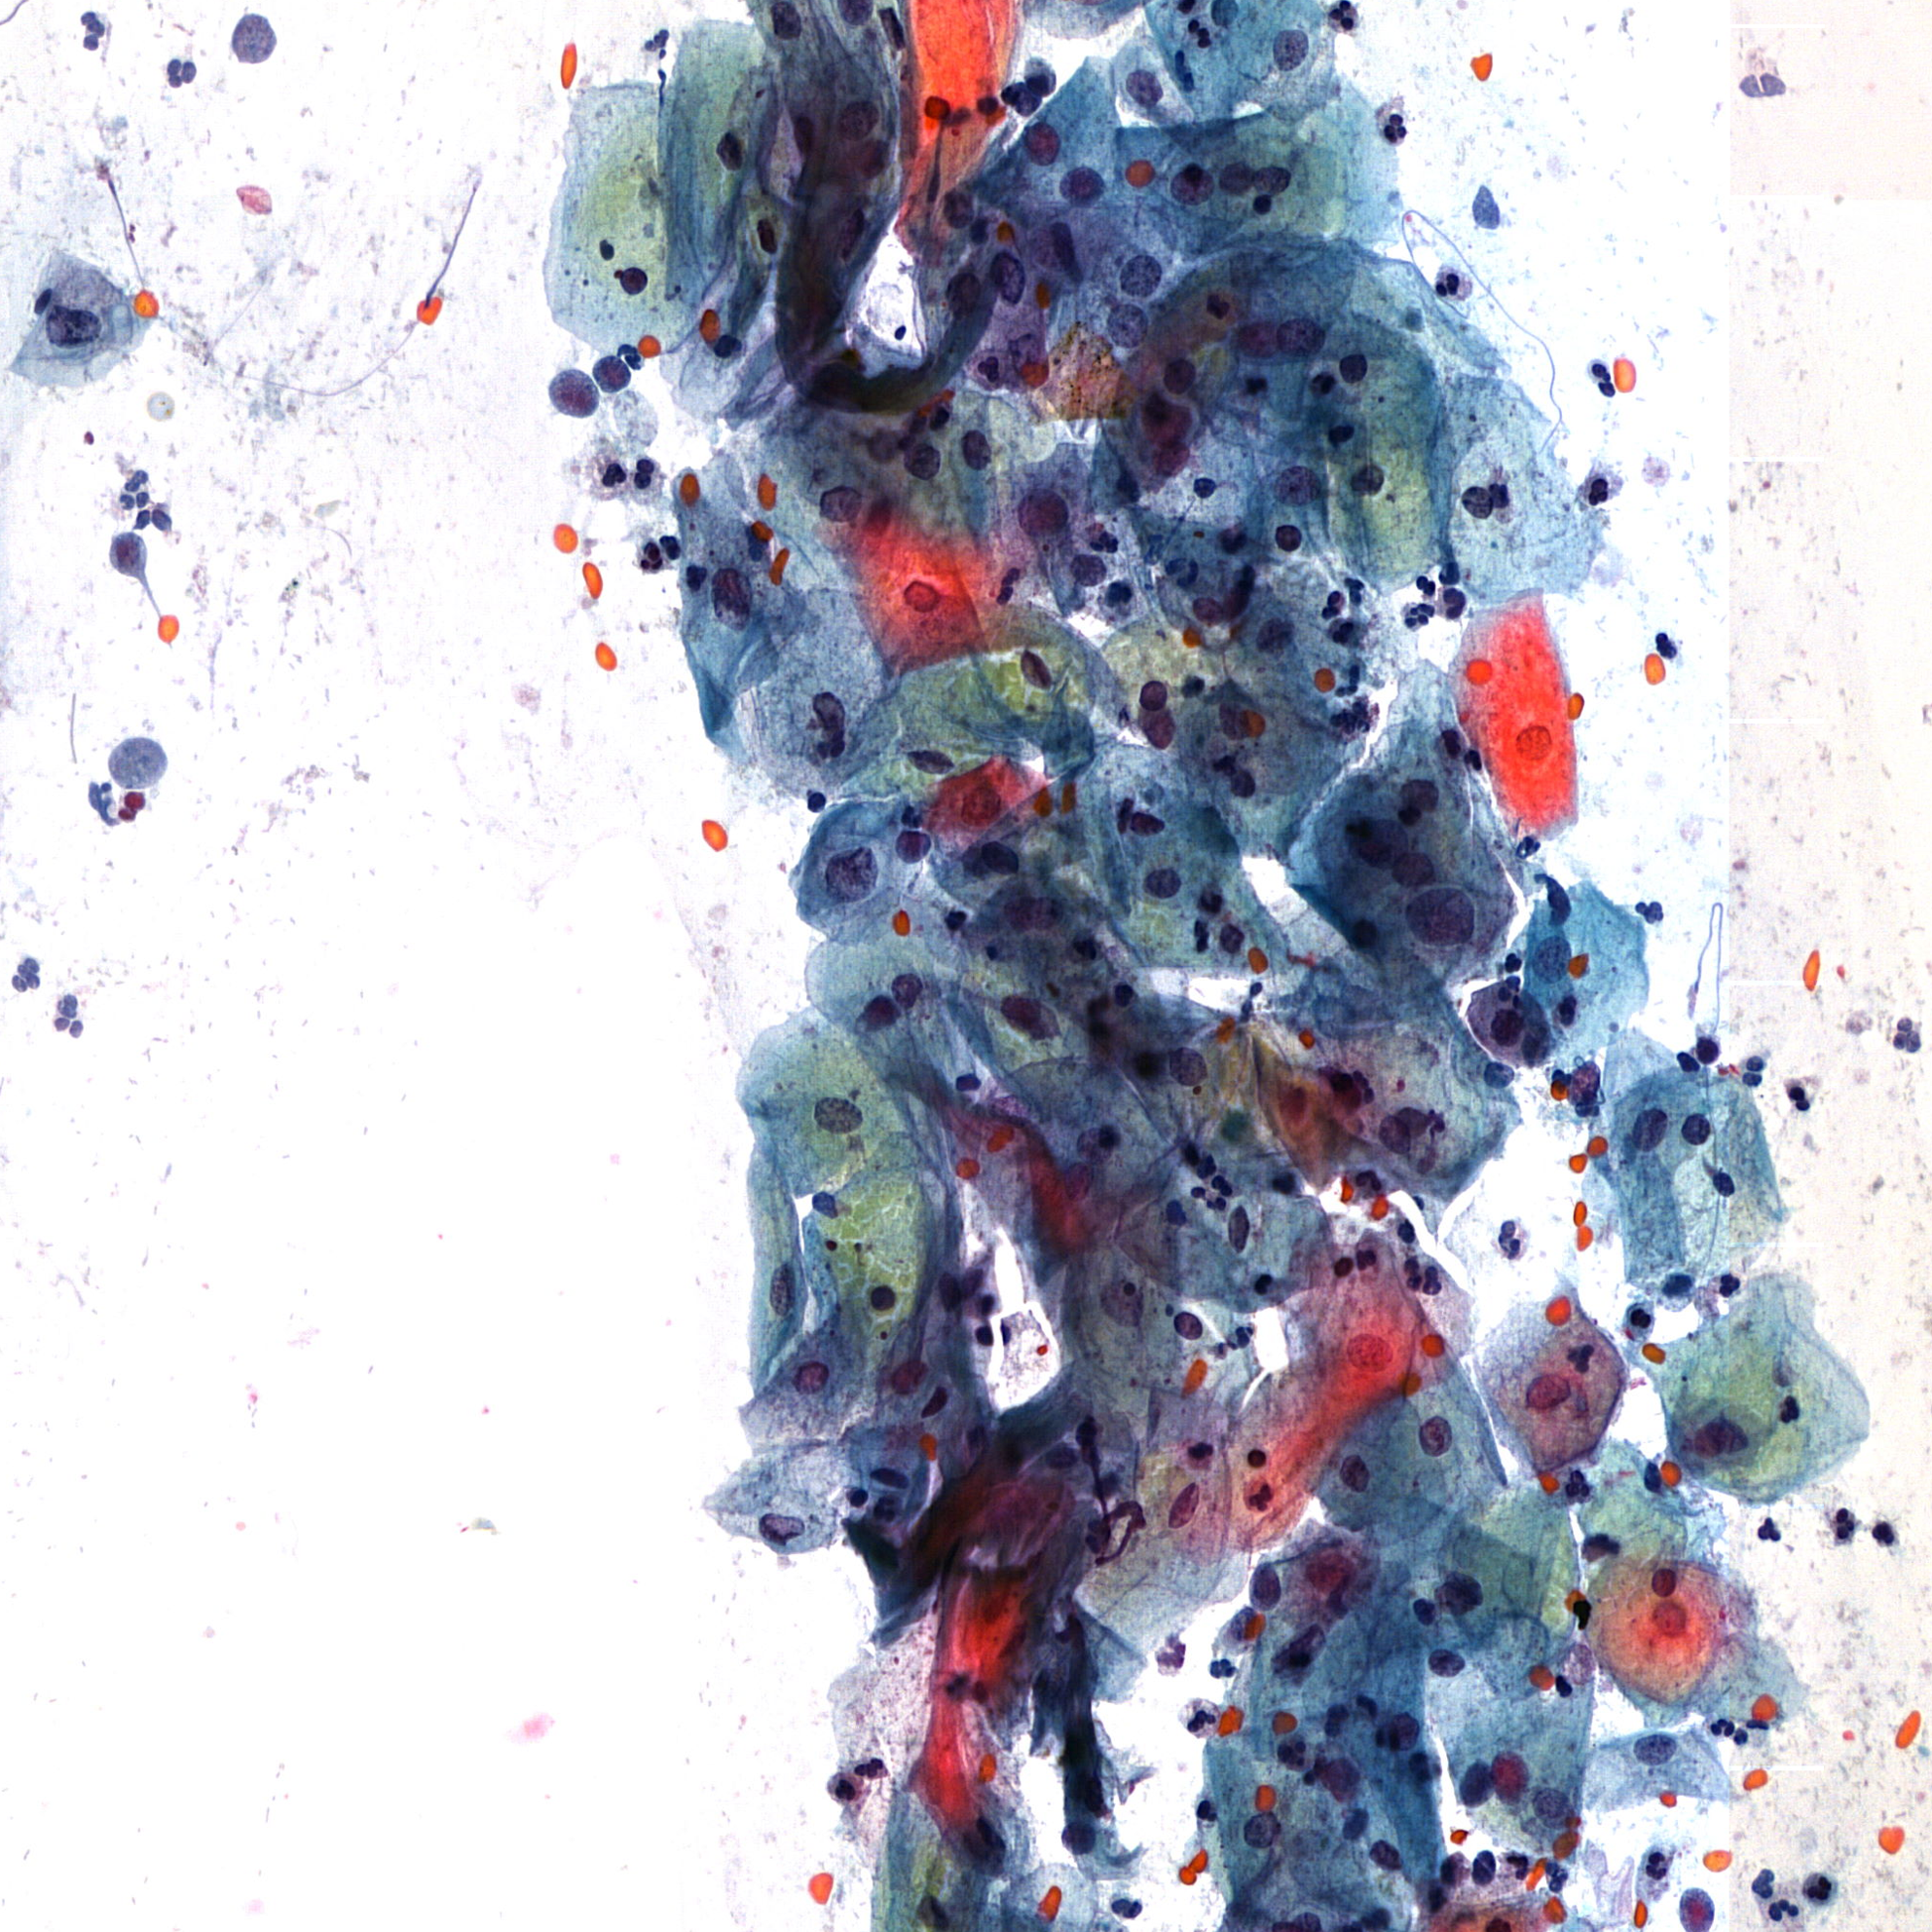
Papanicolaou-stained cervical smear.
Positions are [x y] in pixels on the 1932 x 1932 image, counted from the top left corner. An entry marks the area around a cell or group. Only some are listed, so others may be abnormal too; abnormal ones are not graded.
Abnormal epithelial cells at [69 331]
Abnormal epithelial cells at [1086 375]
Negative for intraepithelial lesion or malignancy (NILM) at [930 589]